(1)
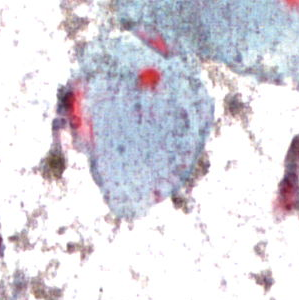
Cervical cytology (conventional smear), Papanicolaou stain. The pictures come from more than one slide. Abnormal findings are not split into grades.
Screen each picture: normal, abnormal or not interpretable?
Read as normal cells (NILM).
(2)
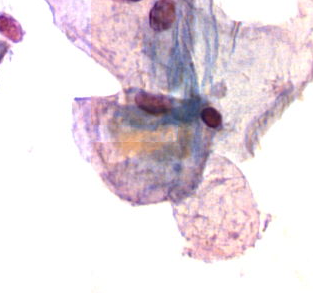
Read as normal cells (NILM).
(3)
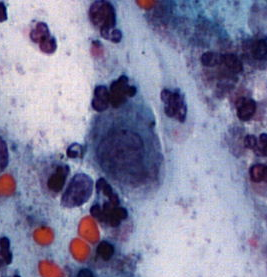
Read as not interpretable.
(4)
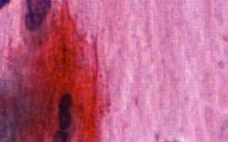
Read as not interpretable.